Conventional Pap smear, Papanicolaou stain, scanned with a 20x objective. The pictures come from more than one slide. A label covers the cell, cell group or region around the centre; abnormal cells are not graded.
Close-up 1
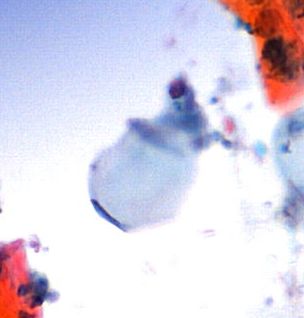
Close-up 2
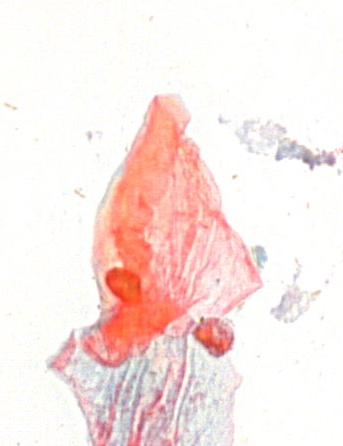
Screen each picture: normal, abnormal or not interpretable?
Close-up 1: unsuitable for assessment
Close-up 2: normal cells (NILM)